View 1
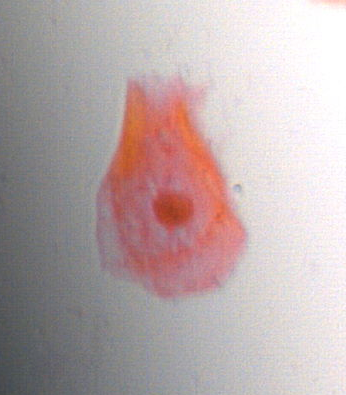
Papanicolaou-stained cervical smear.
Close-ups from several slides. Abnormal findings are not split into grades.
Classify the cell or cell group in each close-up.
Interpretation: negative for intraepithelial lesion or malignancy (NILM).
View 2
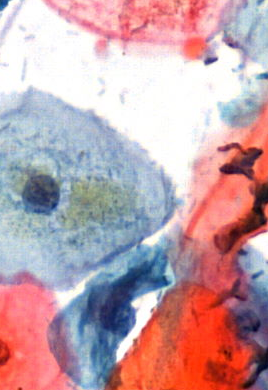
Seen here: negative for intraepithelial lesion or malignancy (NILM).
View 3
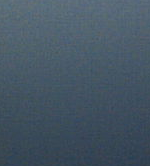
Classified as unsuitable for assessment.
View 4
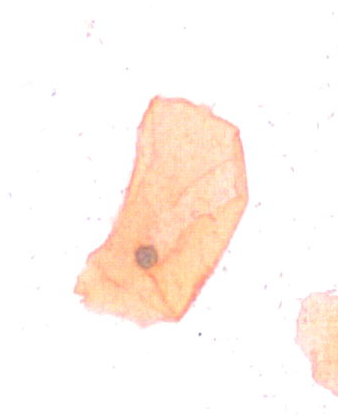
Negative for intraepithelial lesion or malignancy (NILM).
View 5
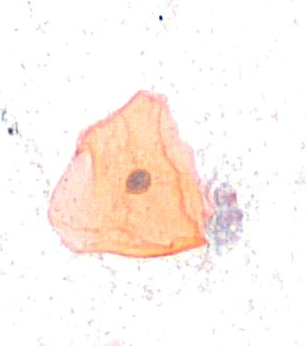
Read as negative for intraepithelial lesion or malignancy (NILM).
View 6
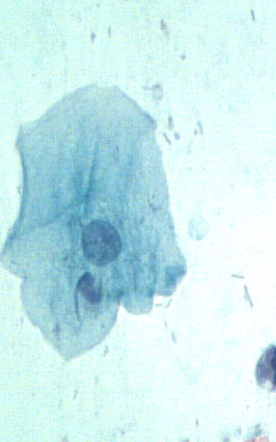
Seen here: negative for intraepithelial lesion or malignancy (NILM).